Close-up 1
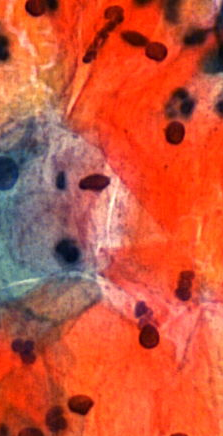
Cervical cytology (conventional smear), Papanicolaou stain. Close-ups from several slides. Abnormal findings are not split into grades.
Screening result: negative for intraepithelial lesion or malignancy (NILM)
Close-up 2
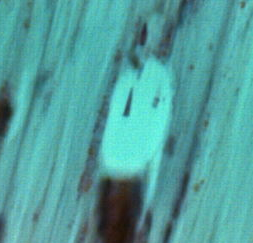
Screening result: not suitable for evaluation
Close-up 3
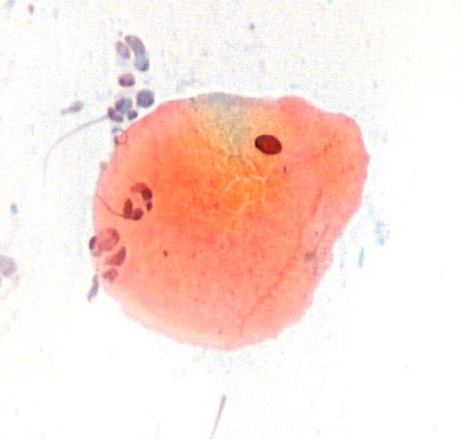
Screening result: negative for intraepithelial lesion or malignancy (NILM)